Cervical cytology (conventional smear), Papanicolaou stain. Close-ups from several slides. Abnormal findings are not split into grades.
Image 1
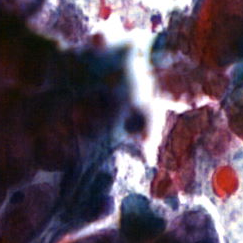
Seen here: not interpretable.
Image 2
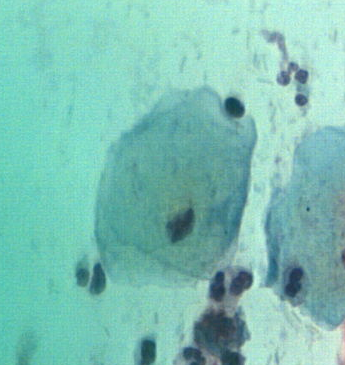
Negative for intraepithelial lesion or malignancy (NILM).
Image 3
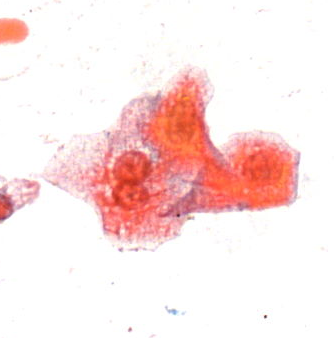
Classified as abnormal epithelial cells.
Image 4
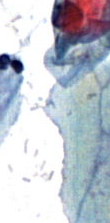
Not interpretable.
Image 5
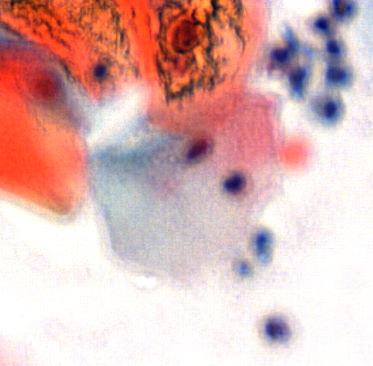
Classified as not interpretable.
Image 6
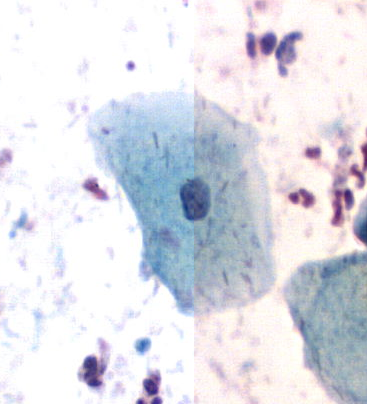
Read as negative for intraepithelial lesion or malignancy (NILM).
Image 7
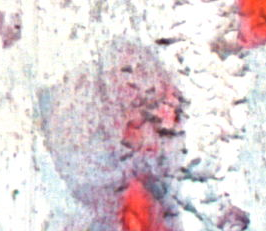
Read as not interpretable.
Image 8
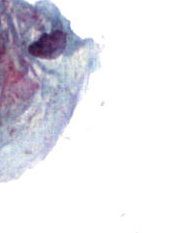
Read as not interpretable.